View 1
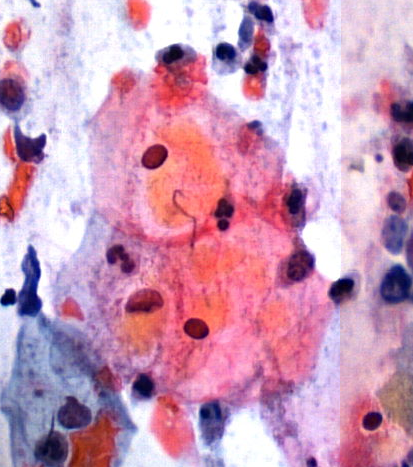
Cervical cytology (conventional smear), Papanicolaou stain.
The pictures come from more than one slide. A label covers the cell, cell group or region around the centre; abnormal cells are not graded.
Interpretation: negative for intraepithelial lesion or malignancy (NILM).
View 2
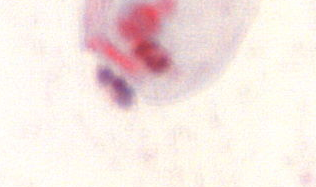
Classified as not interpretable.